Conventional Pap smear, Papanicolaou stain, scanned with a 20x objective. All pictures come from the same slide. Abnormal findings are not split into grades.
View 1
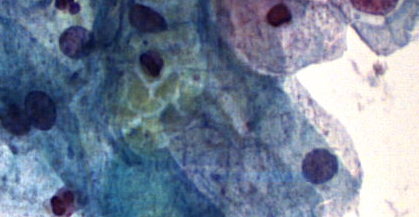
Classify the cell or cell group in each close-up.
Read as negative for intraepithelial lesion or malignancy (NILM).
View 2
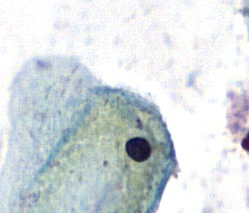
Interpretation: negative for intraepithelial lesion or malignancy (NILM).
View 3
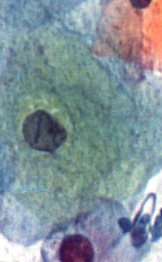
Negative for intraepithelial lesion or malignancy (NILM).
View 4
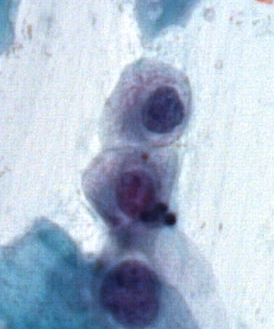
Read as abnormal epithelial cells.